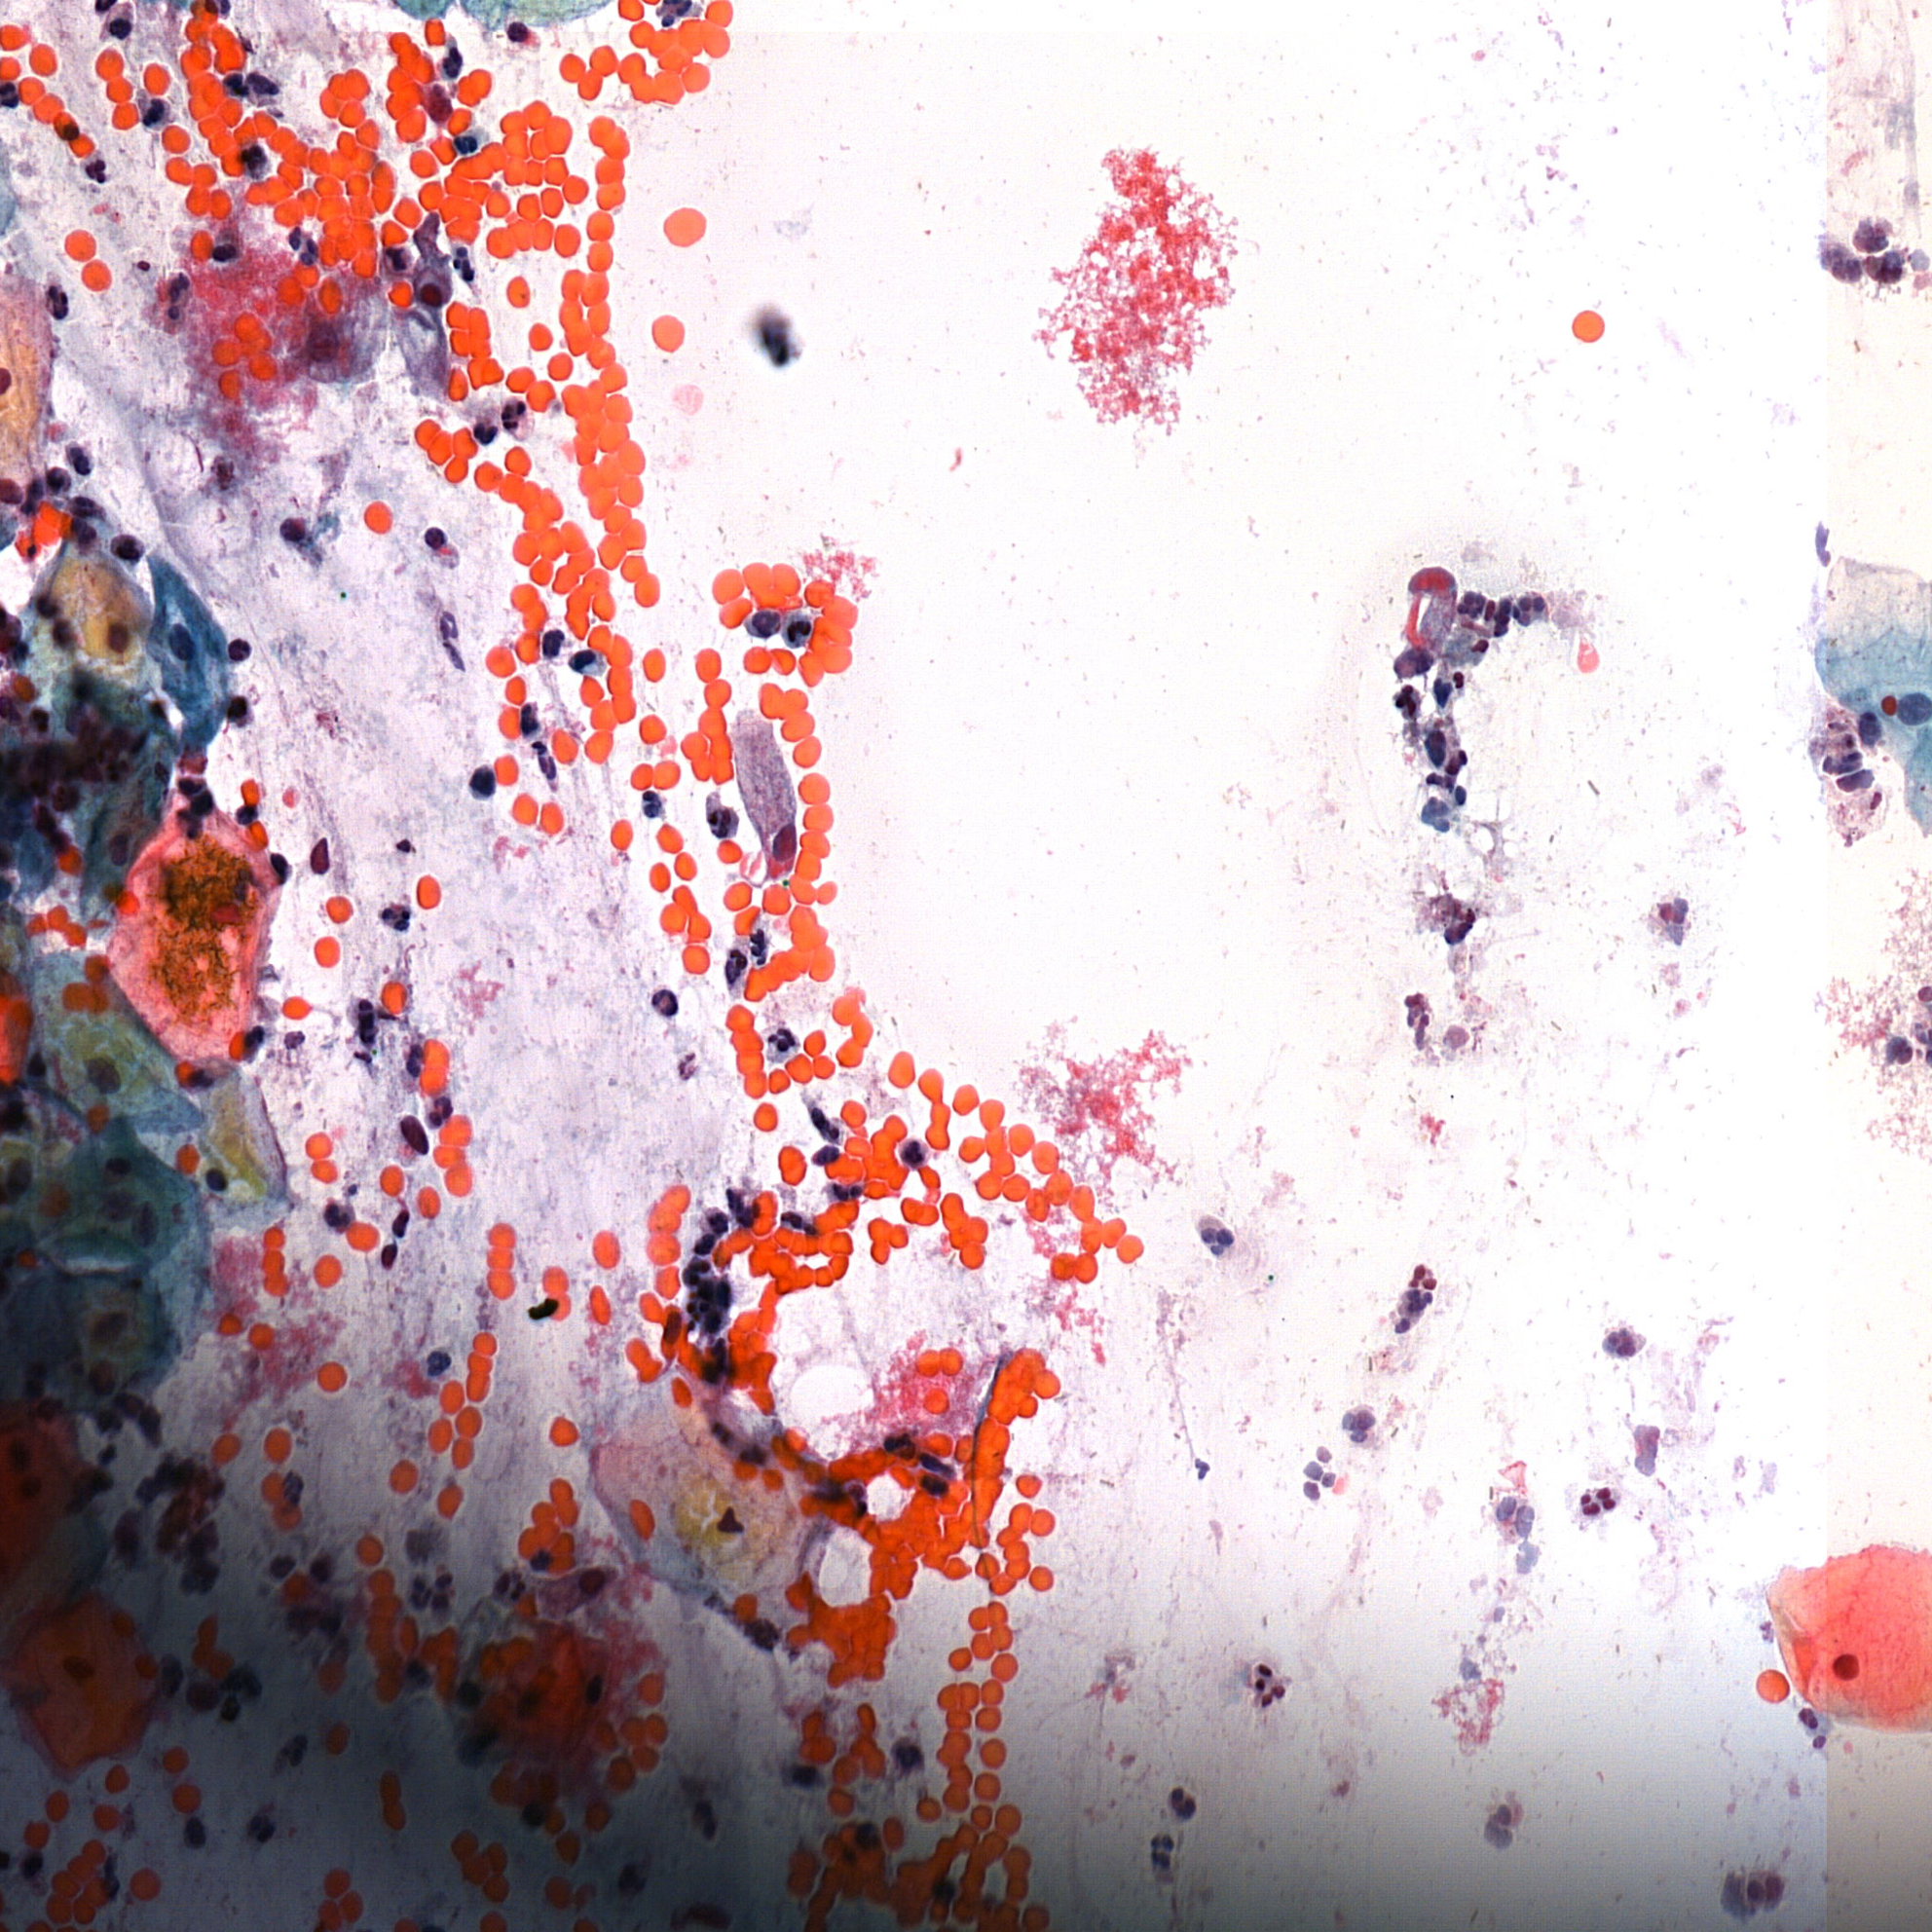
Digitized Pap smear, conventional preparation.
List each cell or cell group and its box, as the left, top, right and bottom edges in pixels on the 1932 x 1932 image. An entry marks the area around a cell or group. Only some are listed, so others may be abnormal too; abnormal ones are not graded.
Normal cells (NILM) at left=494, top=1315, right=810, bottom=1595